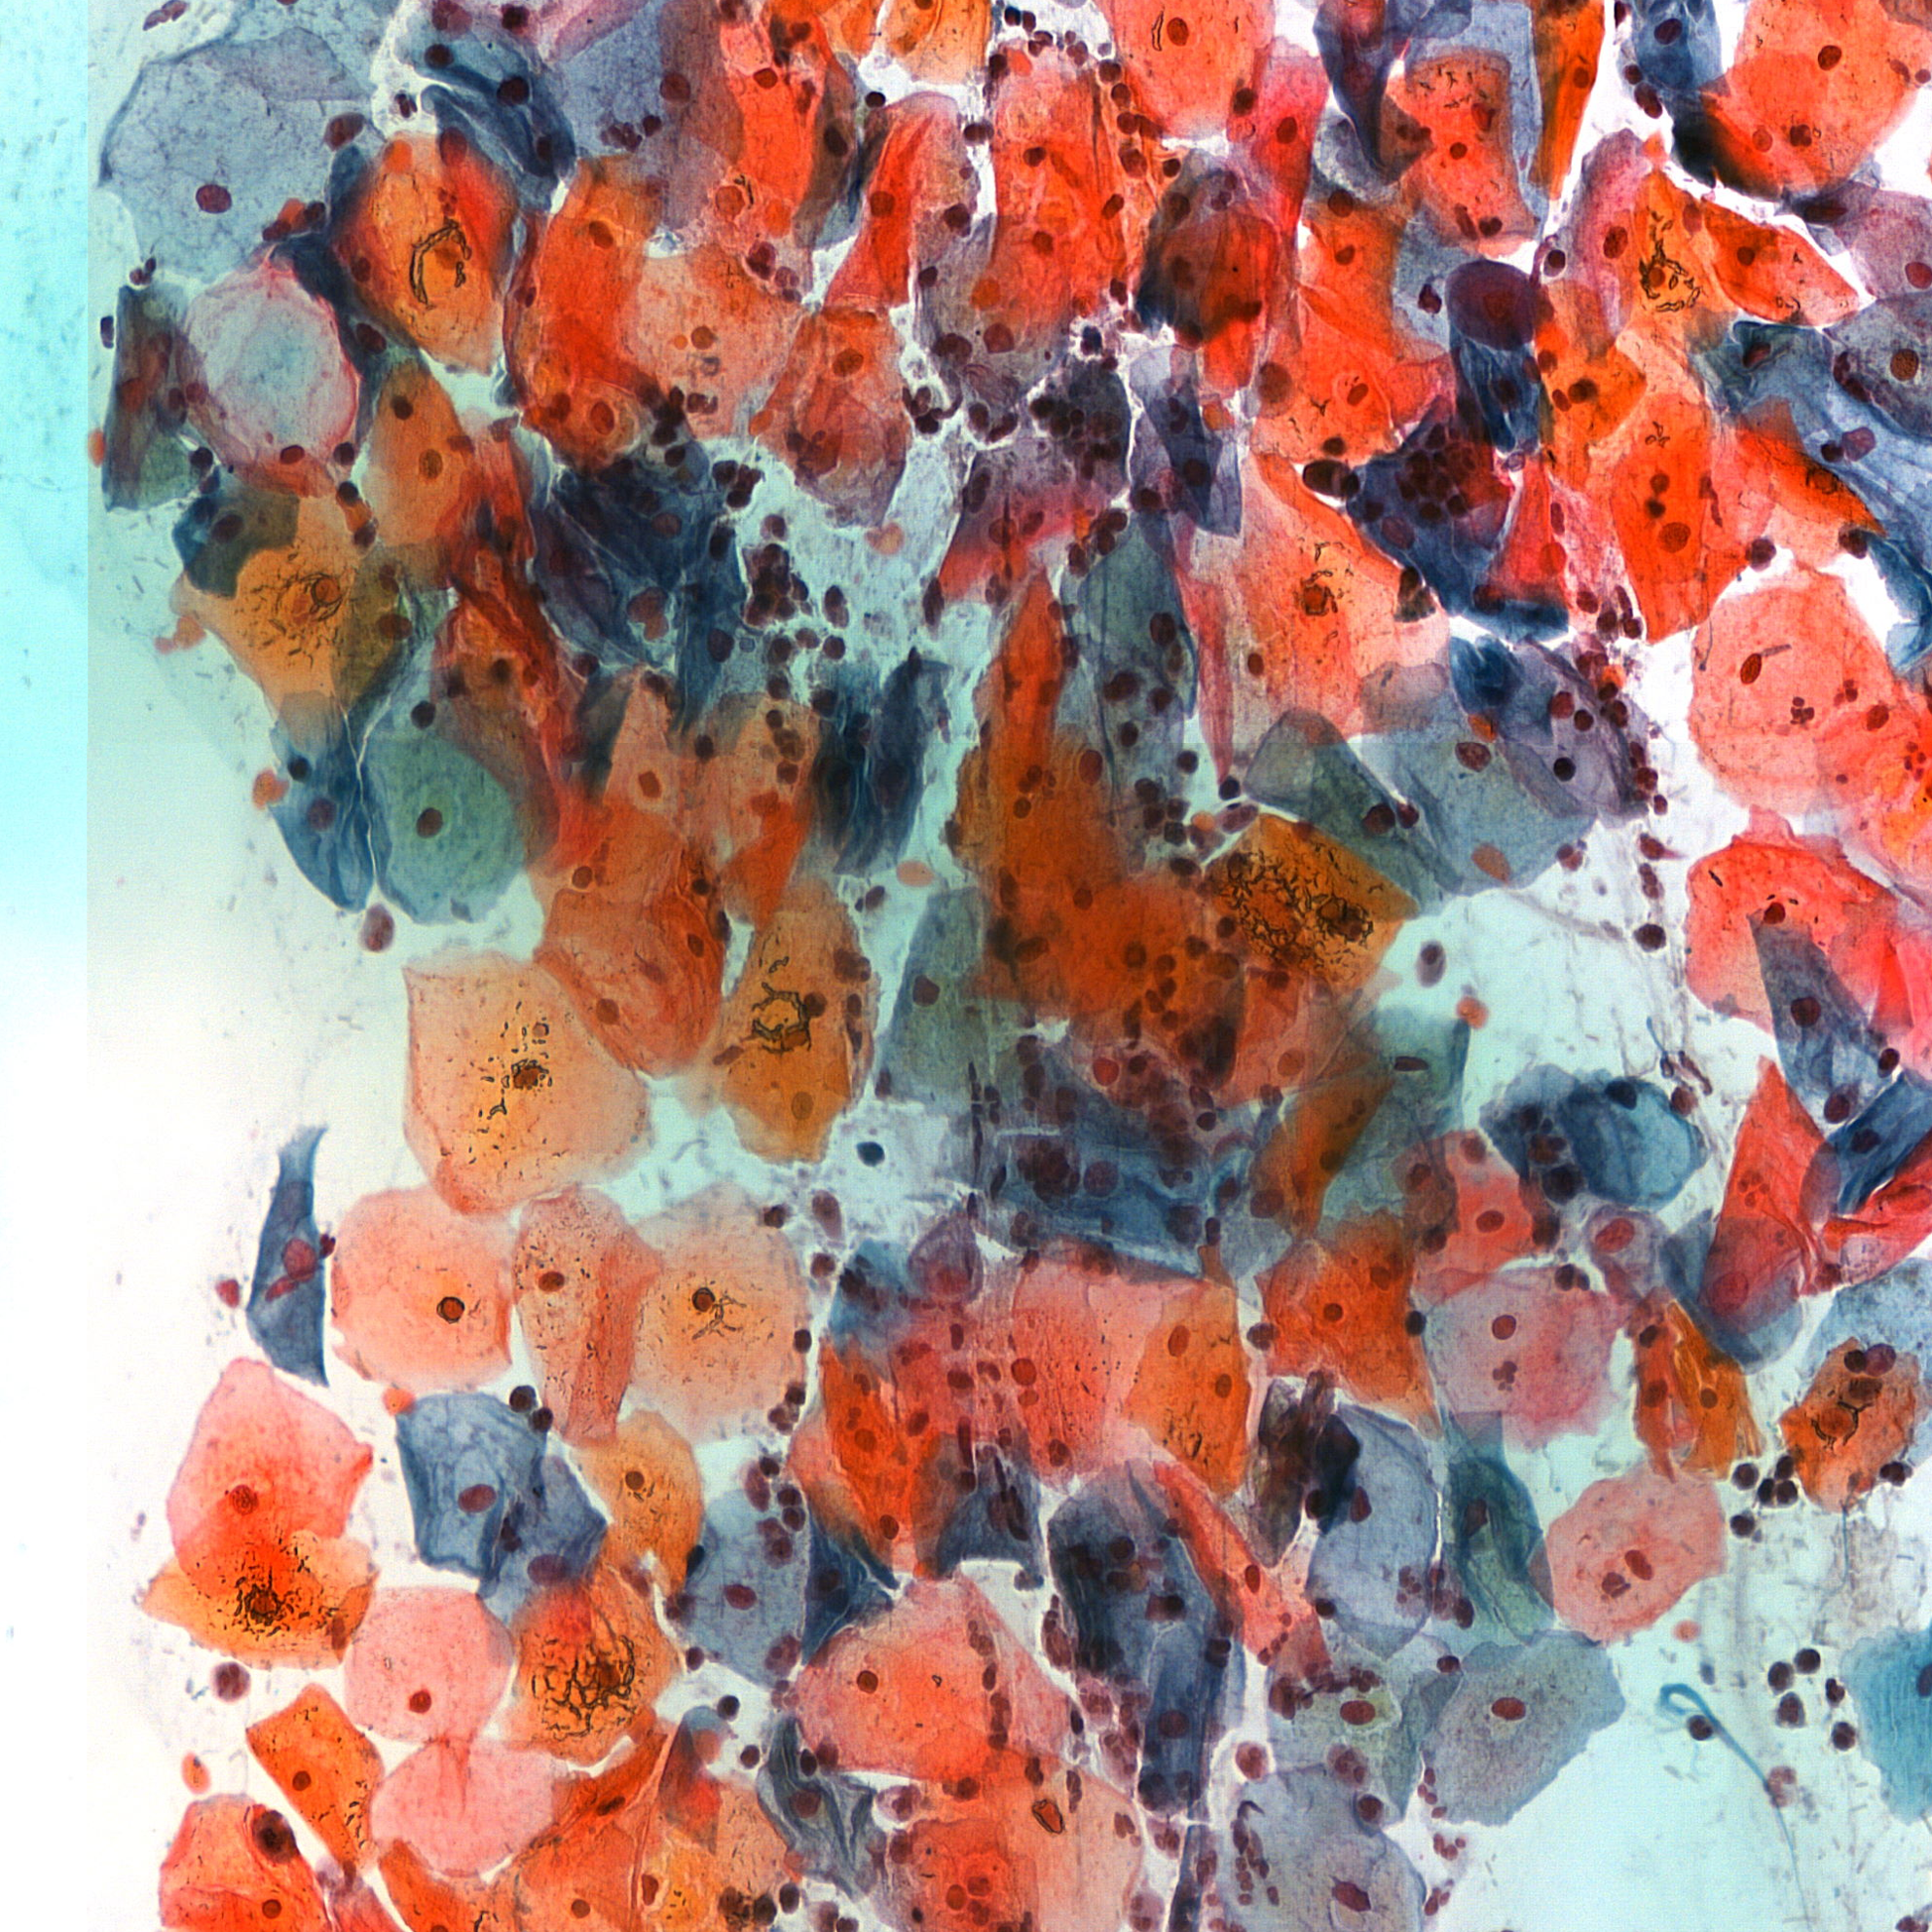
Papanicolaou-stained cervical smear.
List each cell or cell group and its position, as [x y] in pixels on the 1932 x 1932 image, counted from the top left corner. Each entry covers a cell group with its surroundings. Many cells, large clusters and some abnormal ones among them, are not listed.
Normal cells (NILM) at [650 153]
Normal cells (NILM) at [250 177]
Normal cells (NILM) at [738 366]
Normal cells (NILM) at [1511 779]
Normal cells (NILM) at [410 812]
Normal cells (NILM) at [501 1511]
Normal cells (NILM) at [778 1575]